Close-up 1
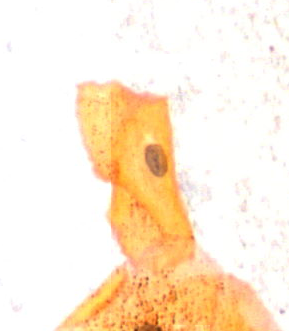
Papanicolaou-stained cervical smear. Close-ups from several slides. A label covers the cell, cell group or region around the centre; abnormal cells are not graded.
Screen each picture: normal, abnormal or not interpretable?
Classified as negative for intraepithelial lesion or malignancy (NILM).
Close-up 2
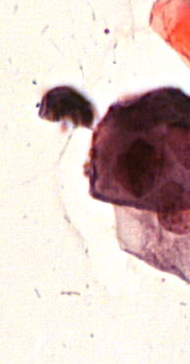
Read as abnormal epithelial cells.
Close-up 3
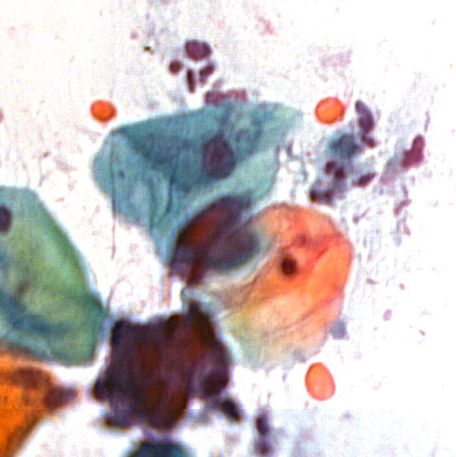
Interpretation: negative for intraepithelial lesion or malignancy (NILM).